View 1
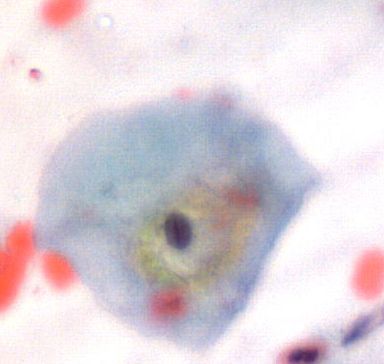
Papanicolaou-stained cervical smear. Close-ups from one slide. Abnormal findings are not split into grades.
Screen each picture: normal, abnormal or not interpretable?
No epithelial abnormality (NILM).
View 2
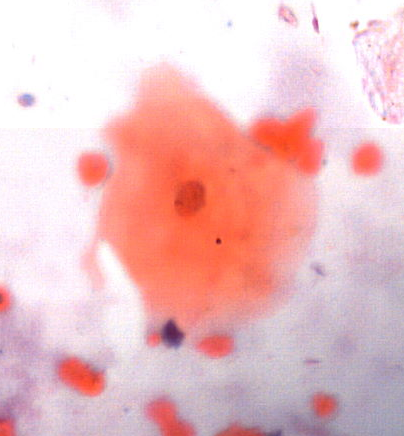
Classified as no epithelial abnormality (NILM).
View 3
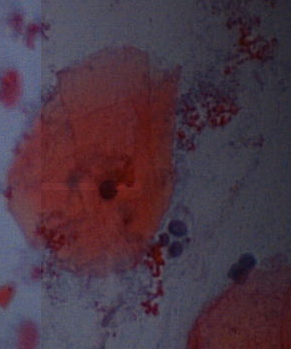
Seen here: no epithelial abnormality (NILM).
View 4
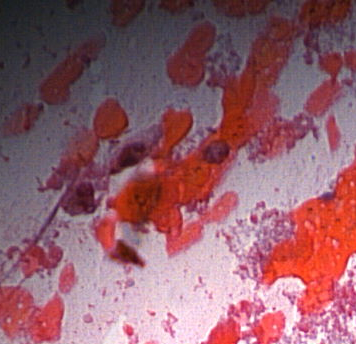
Seen here: not suitable for evaluation.
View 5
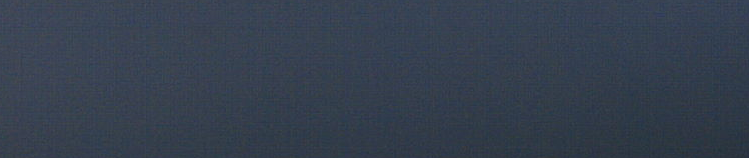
Read as not suitable for evaluation.